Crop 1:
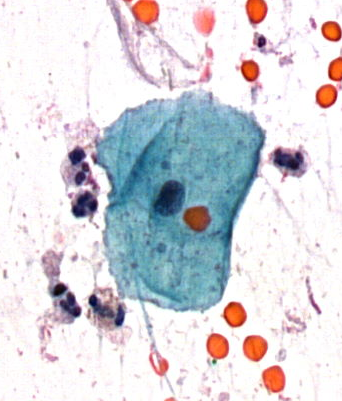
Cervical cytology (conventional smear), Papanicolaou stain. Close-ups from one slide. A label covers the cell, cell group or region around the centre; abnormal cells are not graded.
Screening result: negative for intraepithelial lesion or malignancy (NILM)
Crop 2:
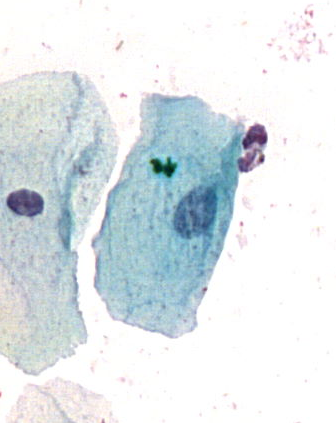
Screening result: negative for intraepithelial lesion or malignancy (NILM)
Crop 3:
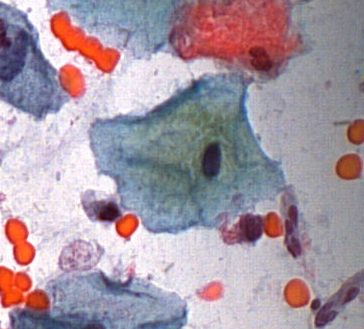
Screening result: negative for intraepithelial lesion or malignancy (NILM)
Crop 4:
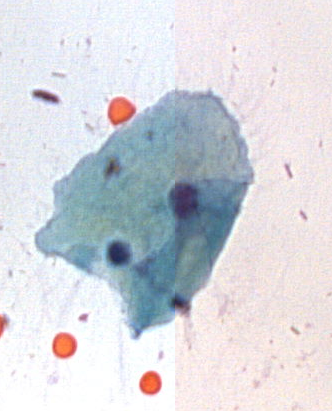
Screening result: negative for intraepithelial lesion or malignancy (NILM)
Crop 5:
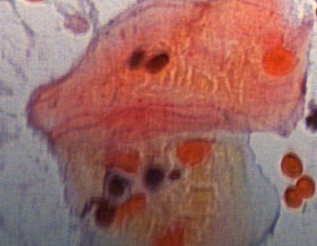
Screening result: negative for intraepithelial lesion or malignancy (NILM)
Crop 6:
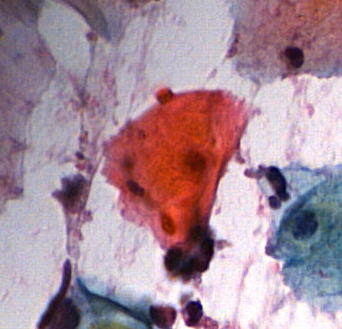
Screening result: negative for intraepithelial lesion or malignancy (NILM)